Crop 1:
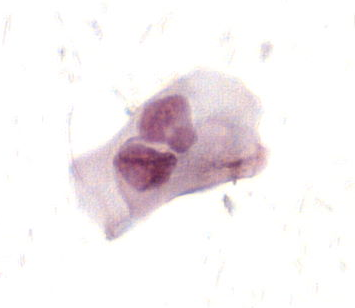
Conventional Pap smear, Papanicolaou stain, scanned with a 20x objective.
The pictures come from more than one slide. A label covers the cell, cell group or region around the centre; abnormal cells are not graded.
Screening result: abnormal cells (epithelial cell abnormality)
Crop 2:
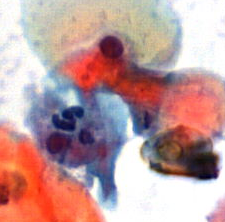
Screening result: no epithelial abnormality (NILM)
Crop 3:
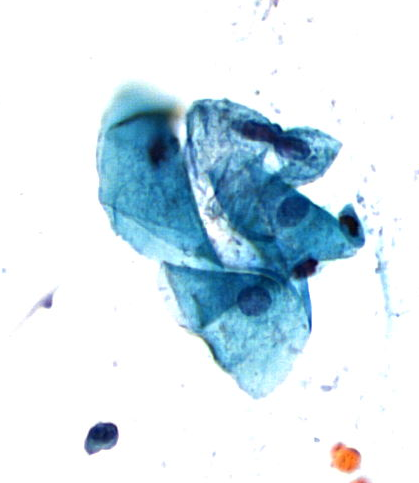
Screening result: no epithelial abnormality (NILM)
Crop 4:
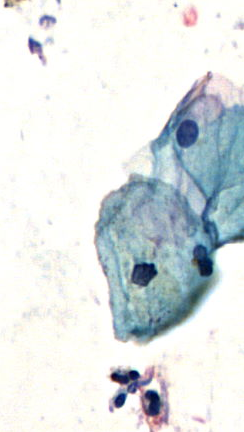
Screening result: no epithelial abnormality (NILM)
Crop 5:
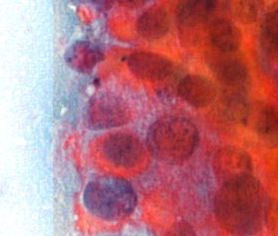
Screening result: abnormal cells (epithelial cell abnormality)